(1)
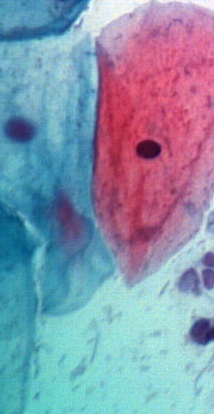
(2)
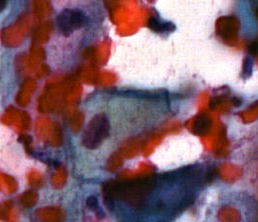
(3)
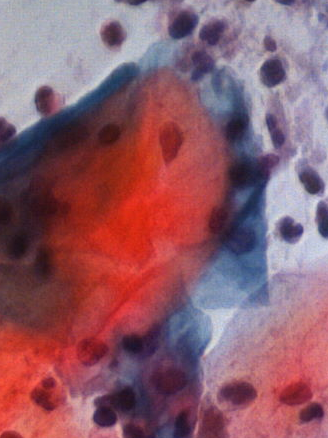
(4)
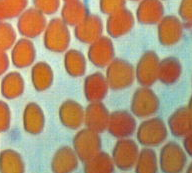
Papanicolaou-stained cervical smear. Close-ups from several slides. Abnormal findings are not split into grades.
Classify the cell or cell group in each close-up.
Image 1: negative for intraepithelial lesion or malignancy (NILM)
Image 2: abnormal epithelial cells
Image 3: negative for intraepithelial lesion or malignancy (NILM)
Image 4: not interpretable